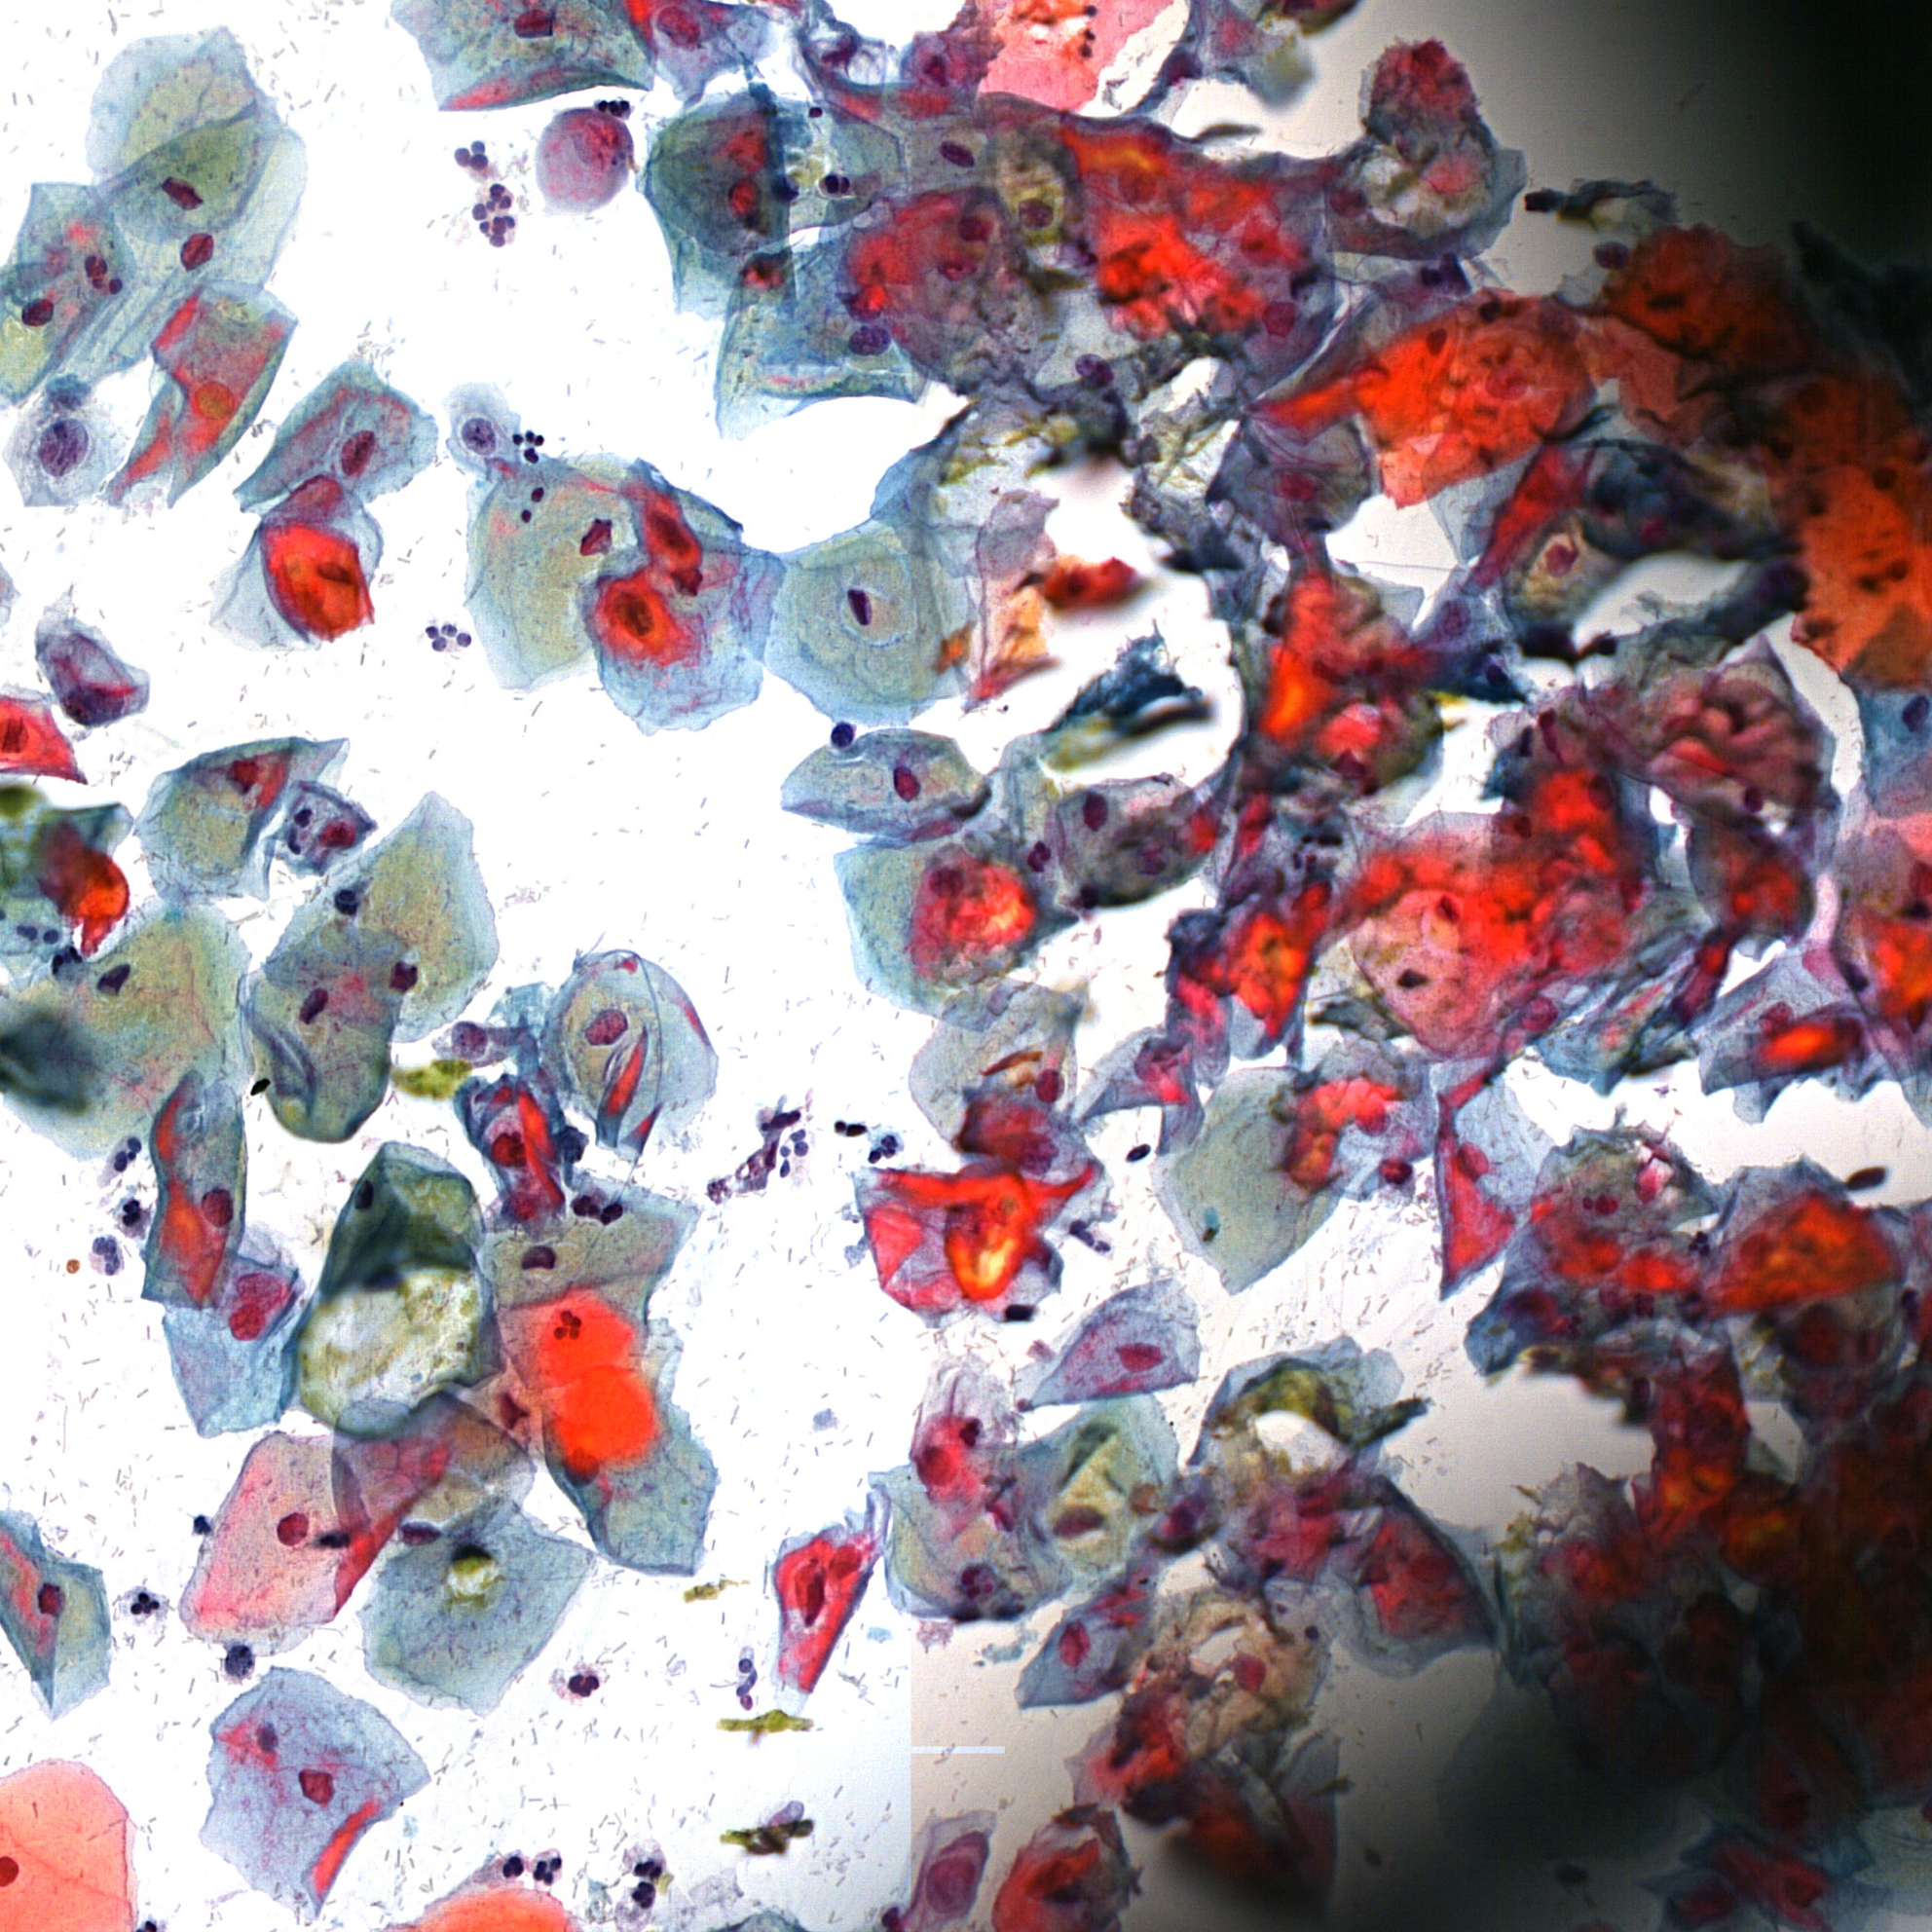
Cervical cytology (conventional smear), Papanicolaou stain.
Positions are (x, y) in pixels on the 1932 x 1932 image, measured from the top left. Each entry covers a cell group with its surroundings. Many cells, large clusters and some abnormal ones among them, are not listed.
Negative for intraepithelial lesion or malignancy (NILM): (1058, 30); (1466, 405); (1133, 1341); (601, 1434); (297, 1541); (56, 1616); (1157, 1731); (308, 1760)
Unsuitable for assessment: (1319, 672); (1519, 886)